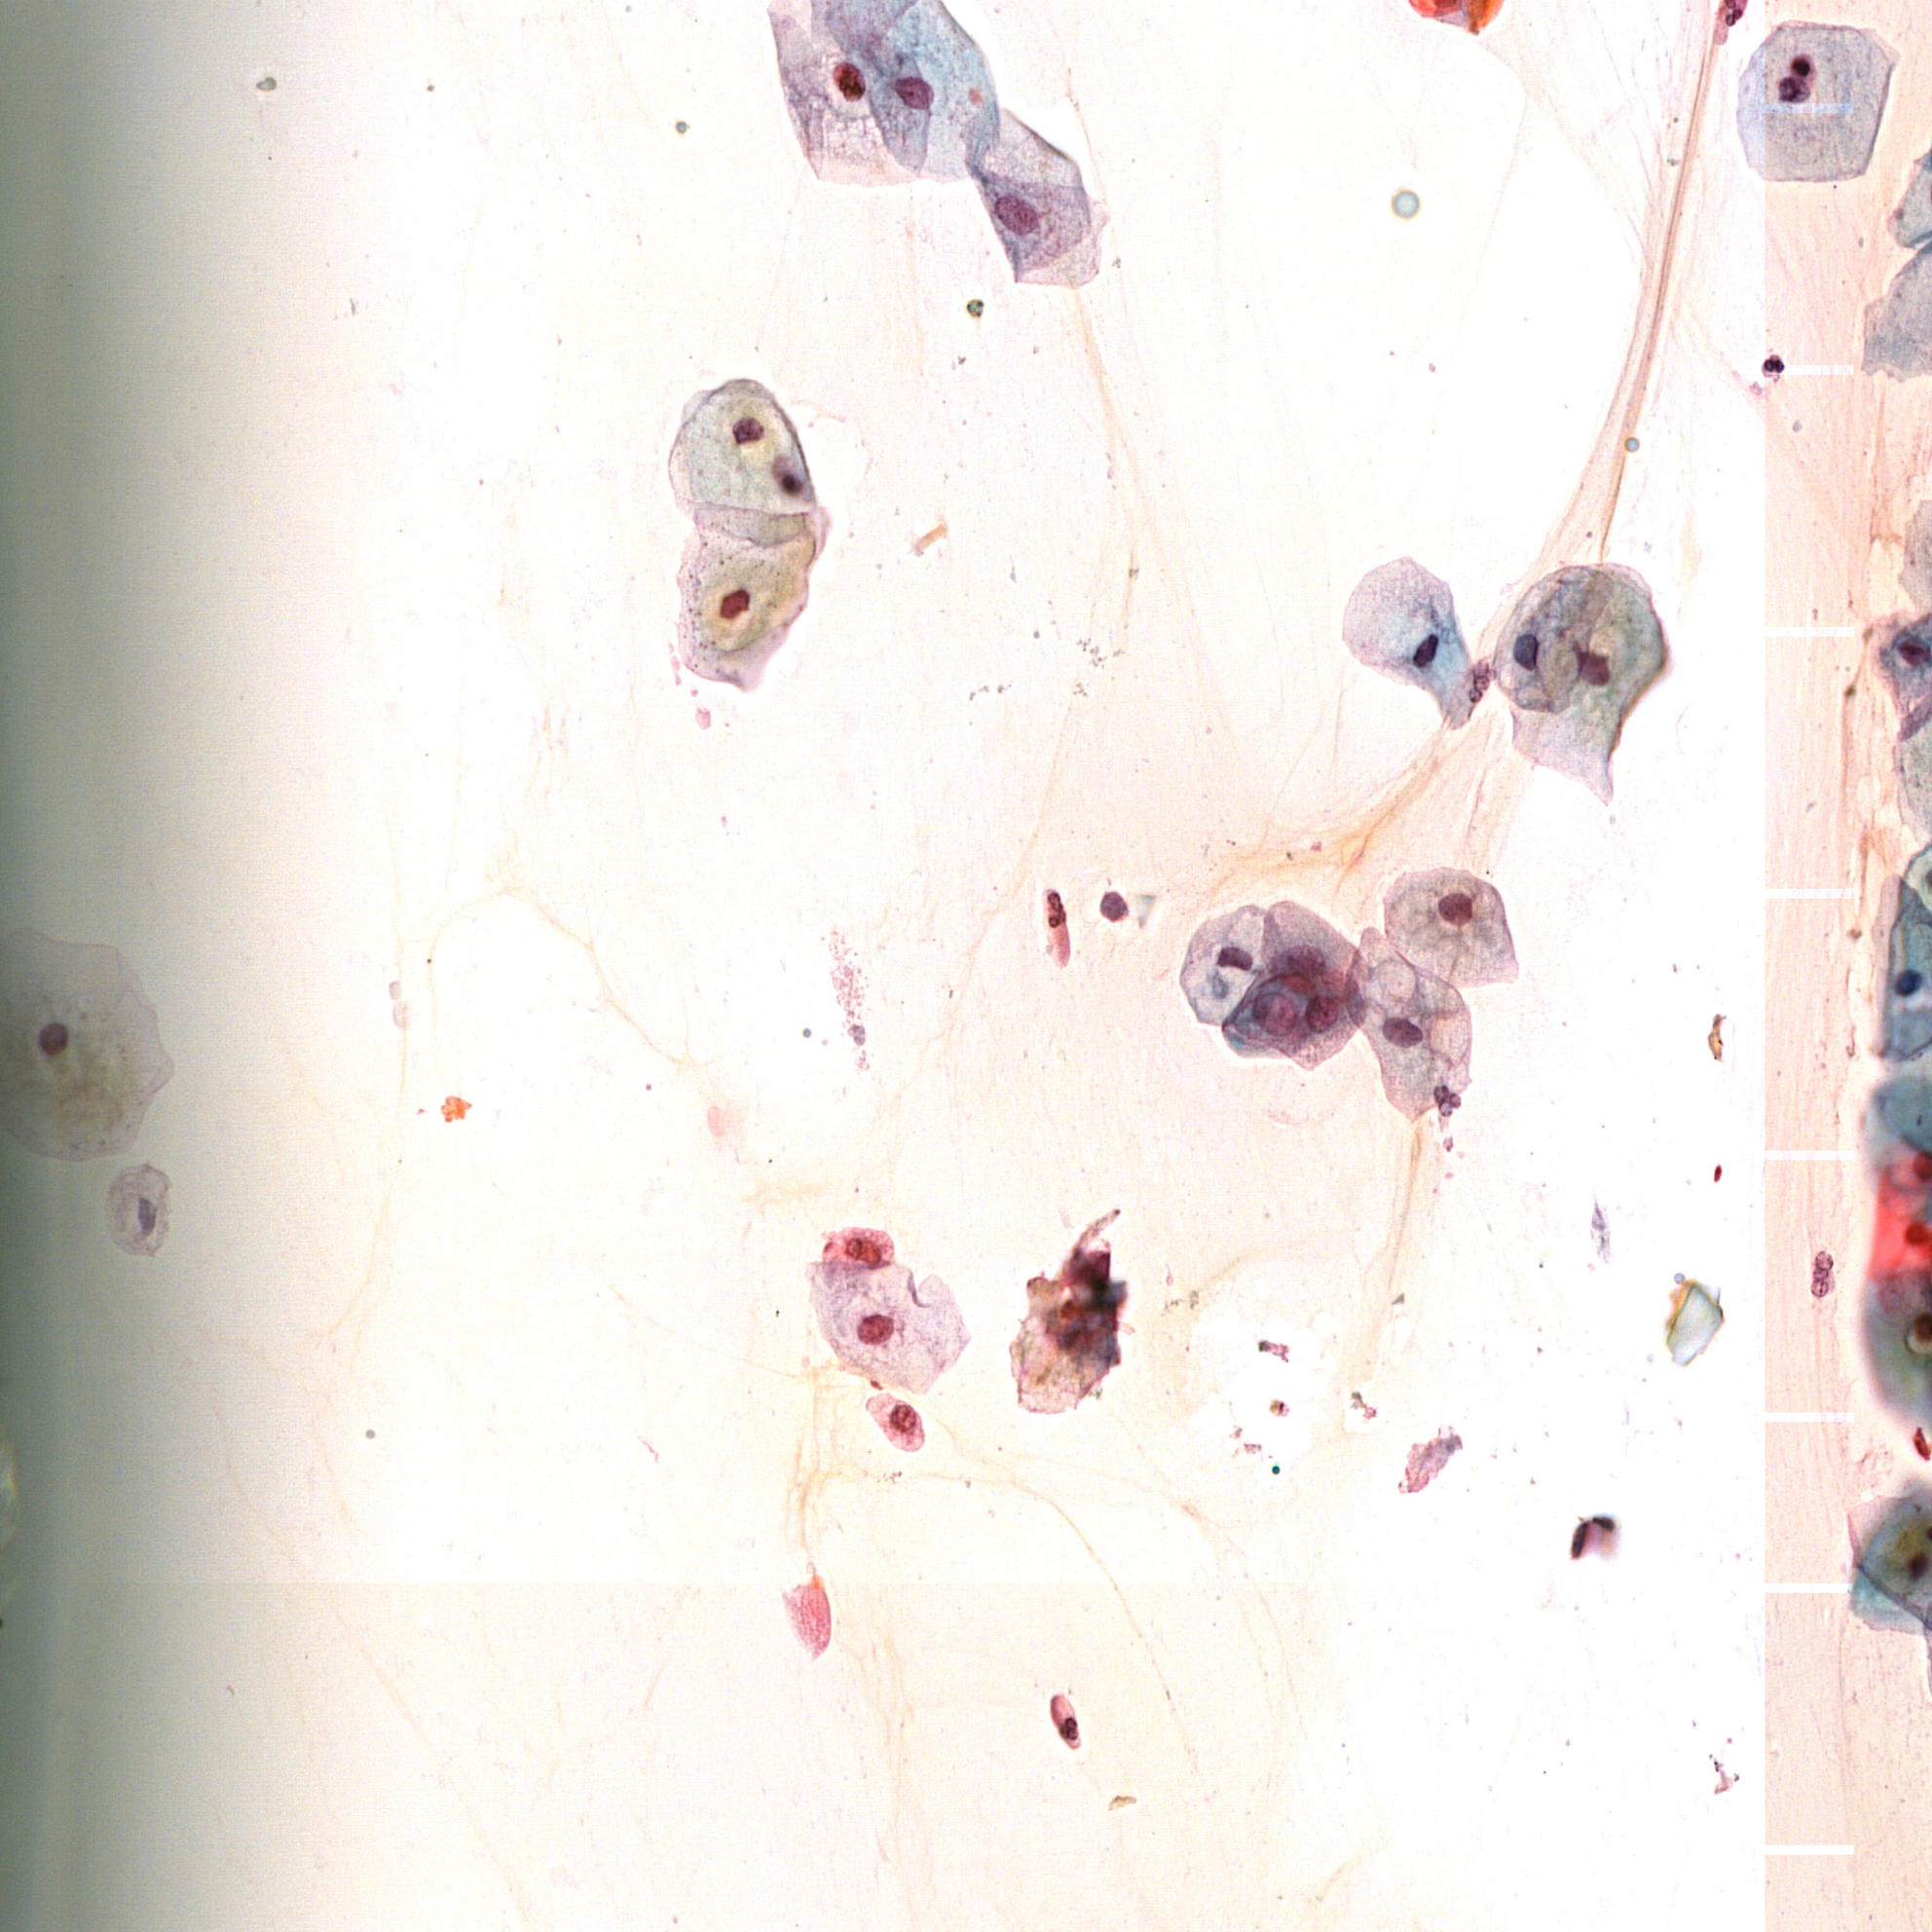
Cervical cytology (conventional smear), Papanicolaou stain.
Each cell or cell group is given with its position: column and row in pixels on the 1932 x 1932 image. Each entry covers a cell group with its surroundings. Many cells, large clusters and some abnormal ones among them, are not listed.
Normal, NILM: column 1828, row 53; column 873, row 108; column 1034, row 203; column 750, row 531; column 1406, row 622; column 1571, row 671; column 887, row 1308